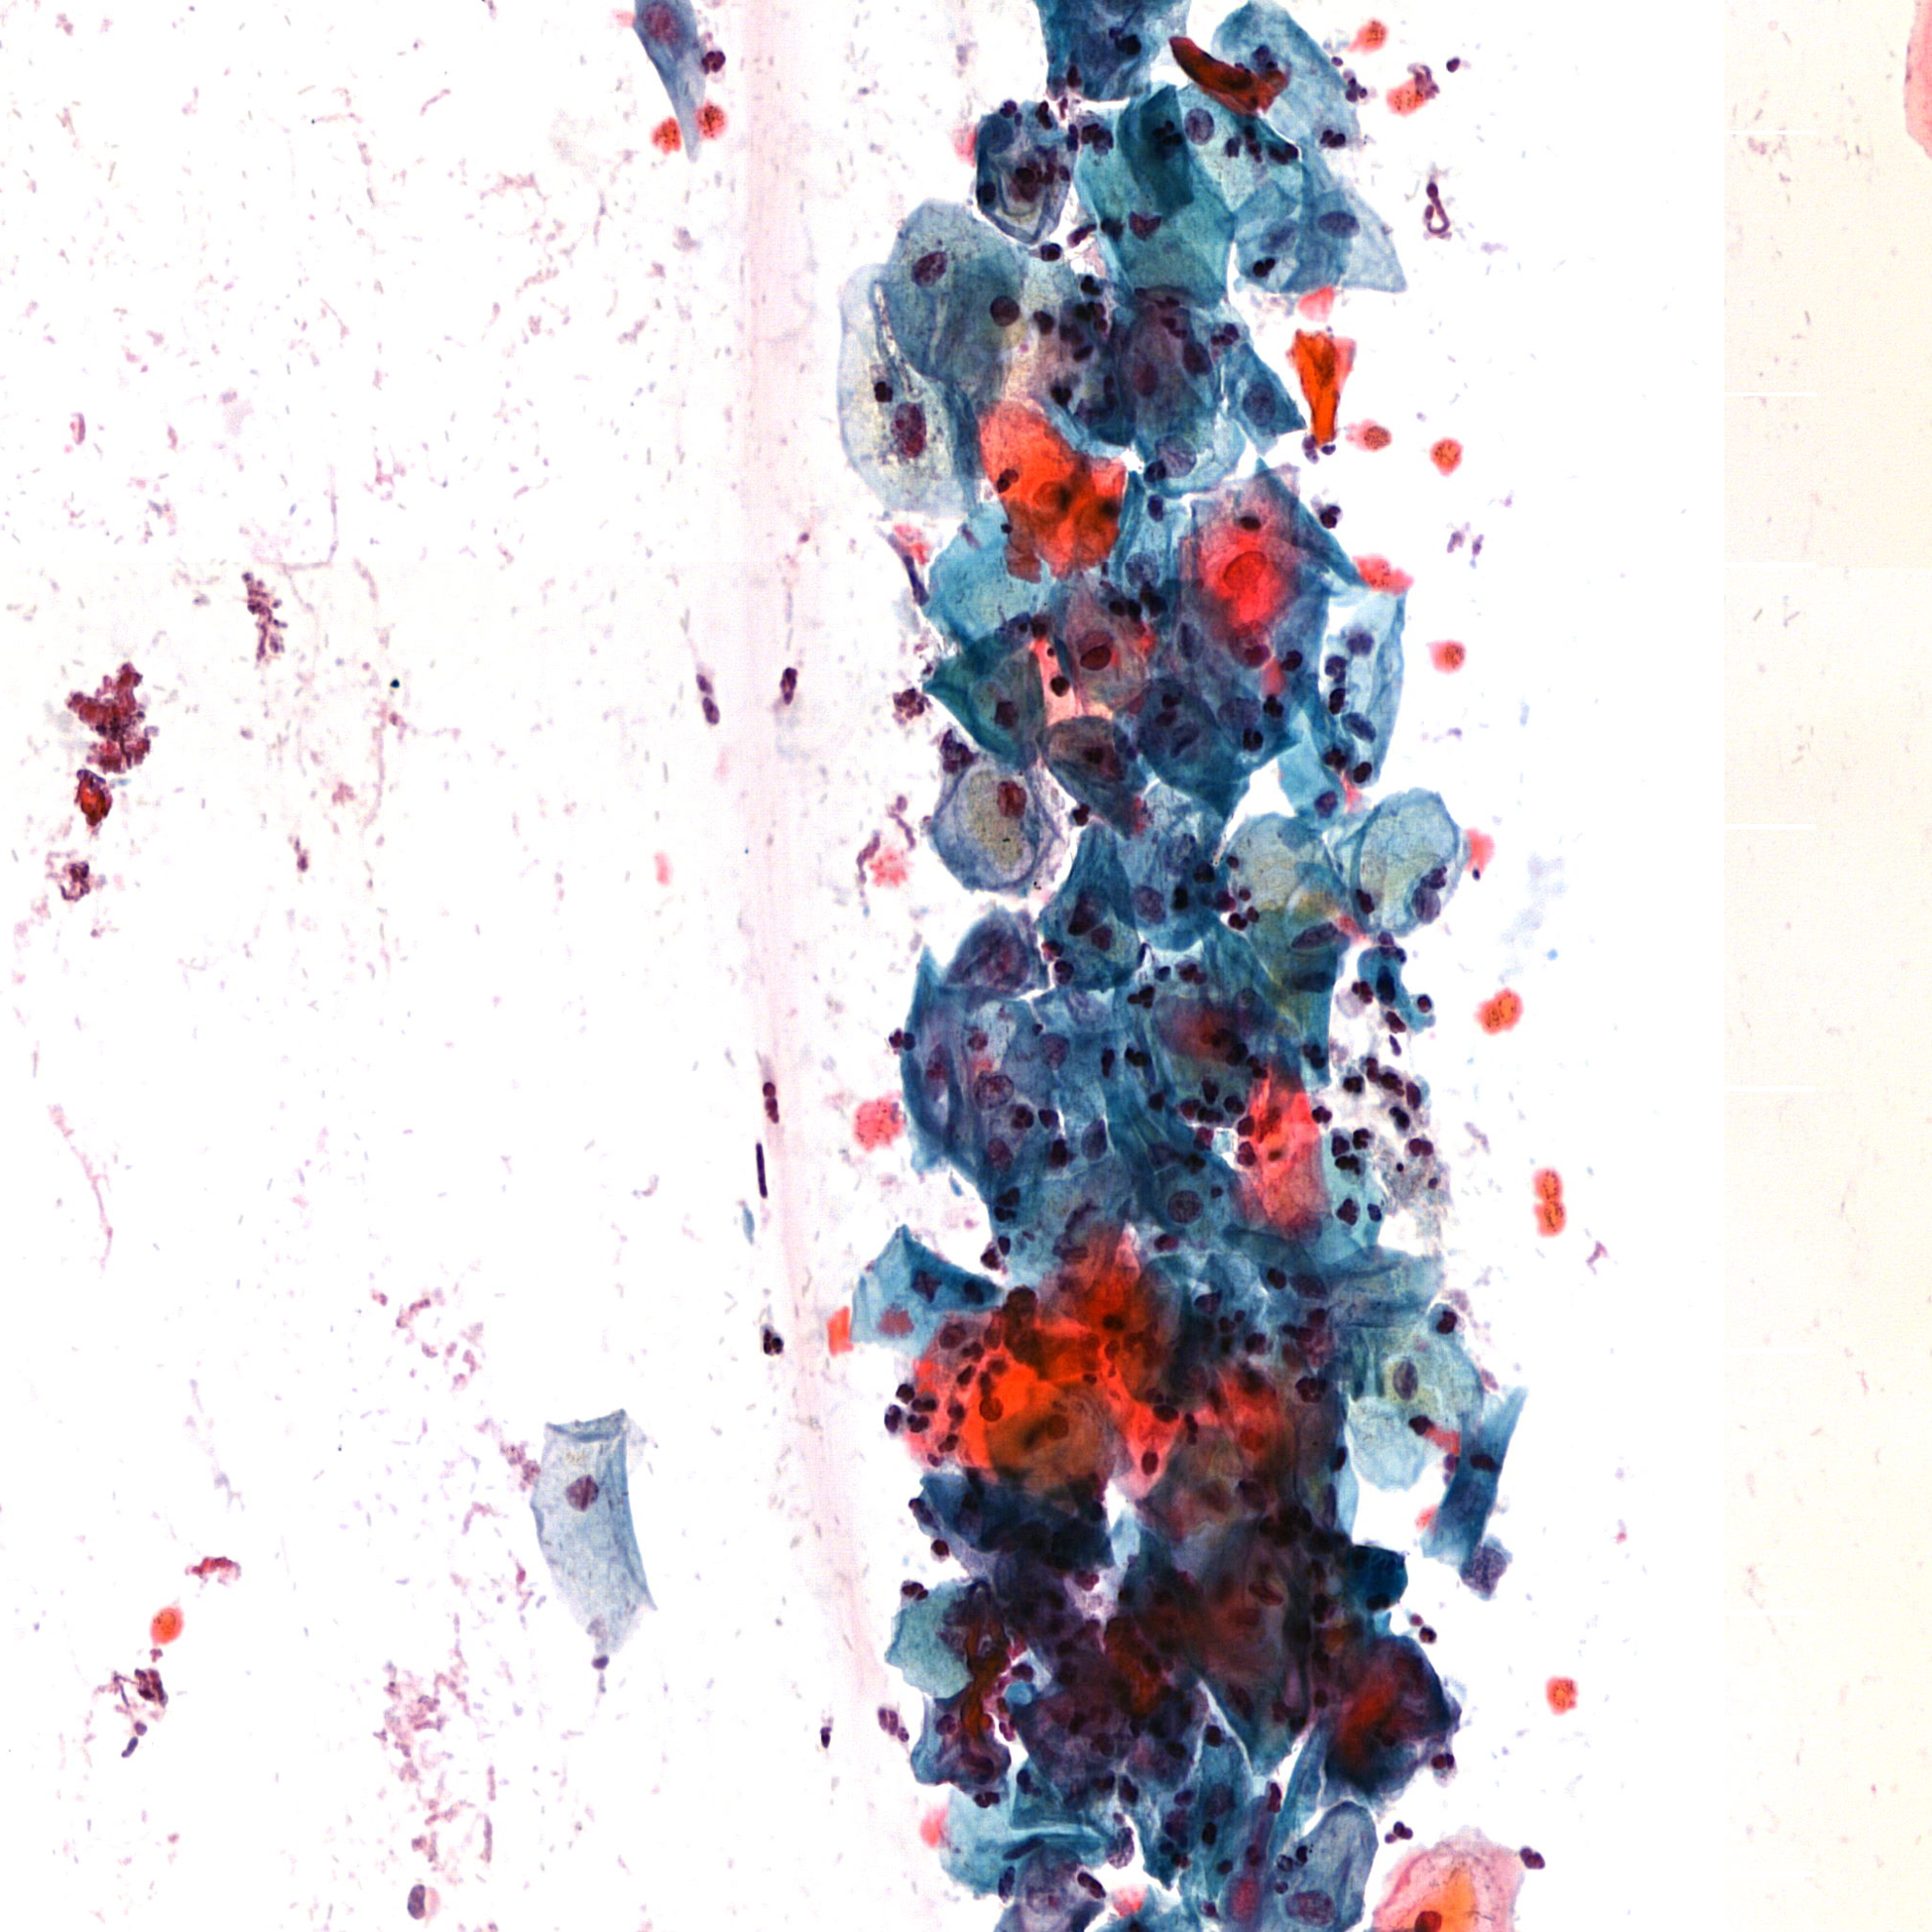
Cervical cytology (conventional smear), Papanicolaou stain.
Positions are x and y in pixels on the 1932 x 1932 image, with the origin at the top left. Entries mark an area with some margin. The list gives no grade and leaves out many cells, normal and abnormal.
Abnormal cells (epithelial cell abnormality): x=1274, y=415; x=986, y=822; x=1104, y=873; x=1159, y=903; x=984, y=1048; x=1294, y=1870
Normal cells (NILM): x=1113, y=47; x=958, y=309; x=1311, y=992; x=927, y=1308; x=592, y=1526
Unsuitable for assessment: x=931, y=1638